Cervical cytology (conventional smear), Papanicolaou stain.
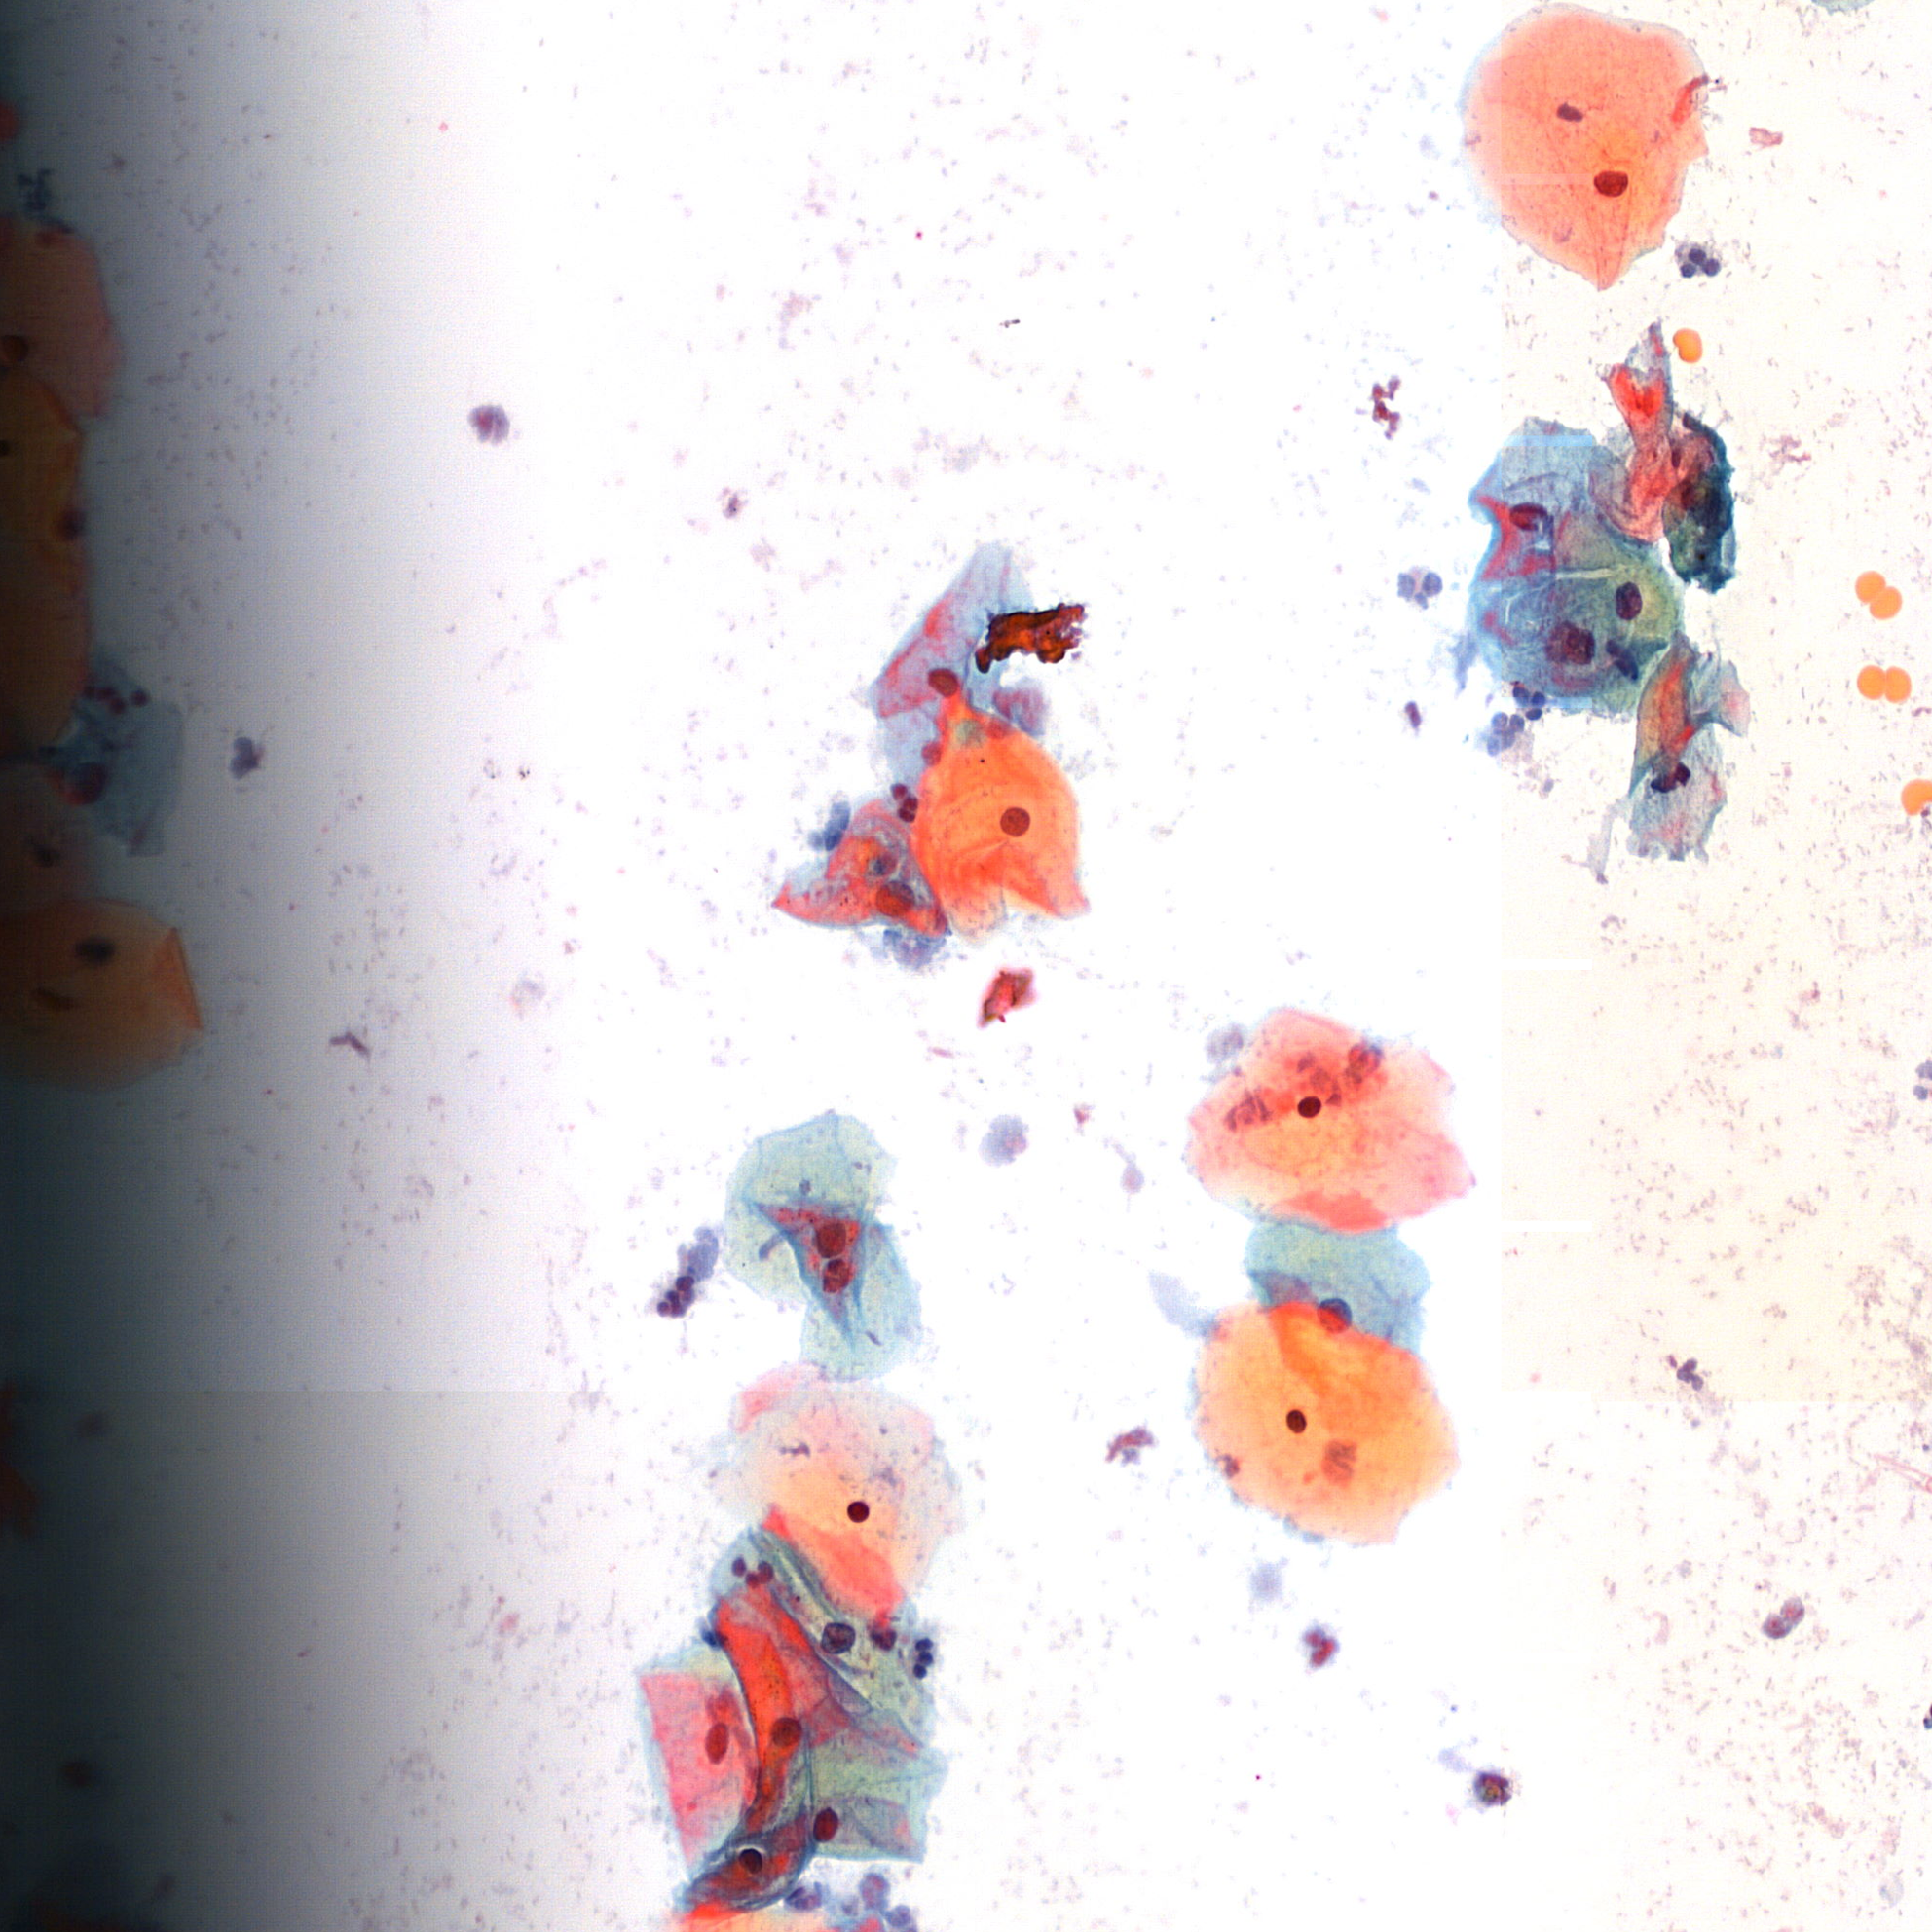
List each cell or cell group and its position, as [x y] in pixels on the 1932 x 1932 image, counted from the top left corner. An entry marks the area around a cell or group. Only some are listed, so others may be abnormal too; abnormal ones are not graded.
No epithelial abnormality (NILM) at [952 662]
No epithelial abnormality (NILM) at [877 857]
No epithelial abnormality (NILM) at [826 1244]
No epithelial abnormality (NILM) at [1339 1274]